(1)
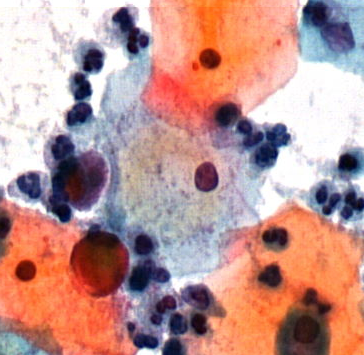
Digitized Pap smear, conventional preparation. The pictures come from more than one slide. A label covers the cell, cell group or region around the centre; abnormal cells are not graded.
Screening result: normal cells (NILM)
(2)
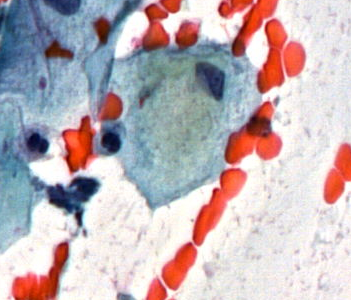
Screening result: normal cells (NILM)
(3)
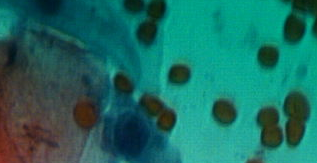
Screening result: not suitable for evaluation
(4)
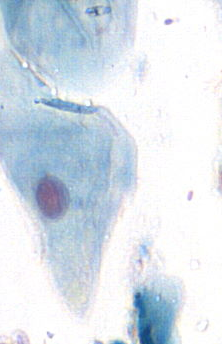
Screening result: normal cells (NILM)
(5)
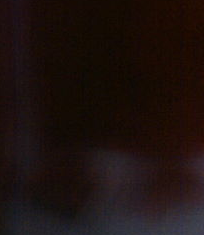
Screening result: not suitable for evaluation